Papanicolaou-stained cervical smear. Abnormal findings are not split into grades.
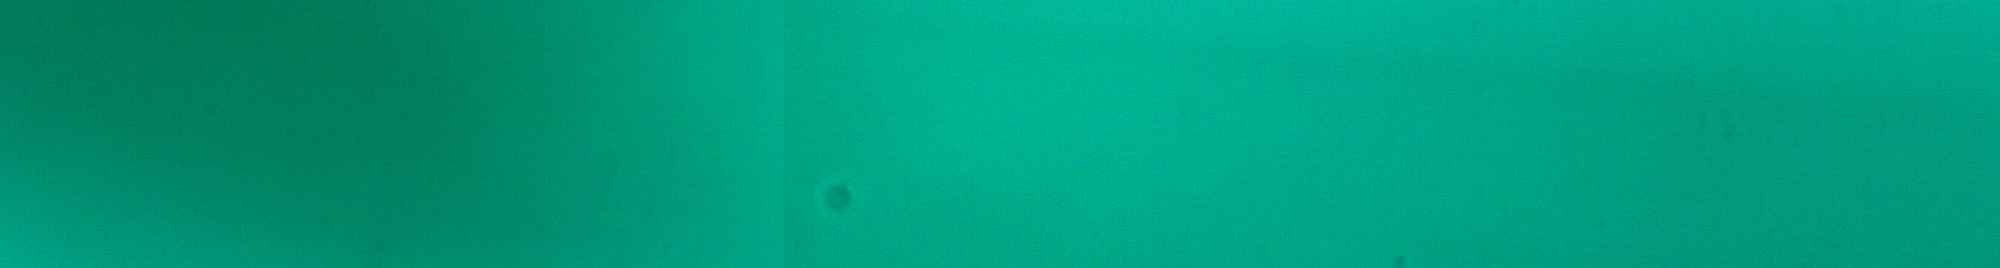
Not interpretable.